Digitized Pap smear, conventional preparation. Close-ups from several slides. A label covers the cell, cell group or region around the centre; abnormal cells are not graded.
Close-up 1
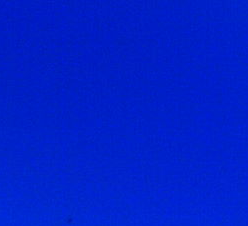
Unsuitable for assessment.
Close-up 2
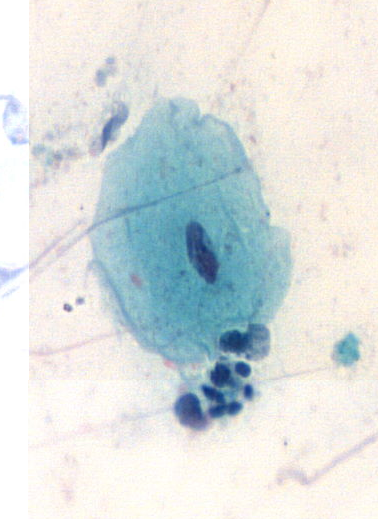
Interpretation: no epithelial abnormality (NILM).
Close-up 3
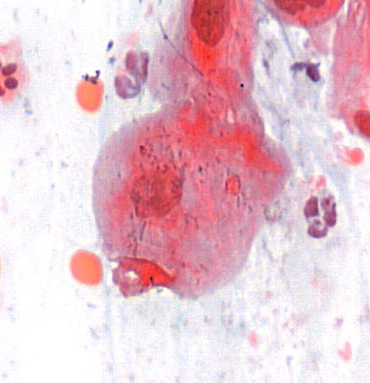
Abnormal cells (epithelial cell abnormality).